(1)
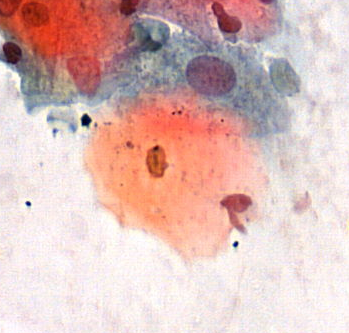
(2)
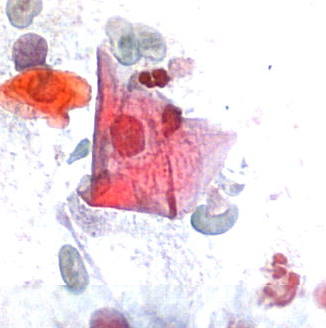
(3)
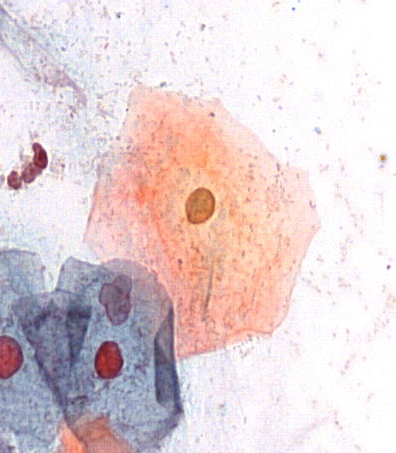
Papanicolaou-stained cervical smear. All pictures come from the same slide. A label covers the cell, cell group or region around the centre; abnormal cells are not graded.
Image 1: normal cells (NILM)
Image 2: normal cells (NILM)
Image 3: normal cells (NILM)